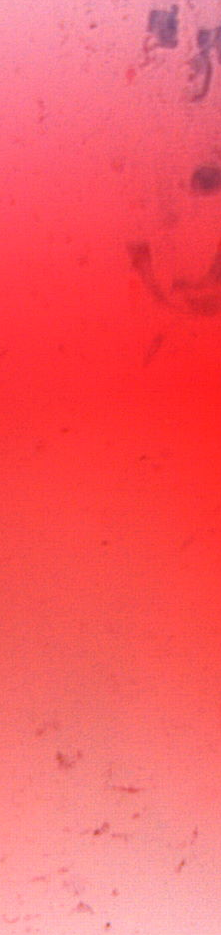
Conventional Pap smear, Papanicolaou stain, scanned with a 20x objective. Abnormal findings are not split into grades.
Read as not suitable for evaluation.